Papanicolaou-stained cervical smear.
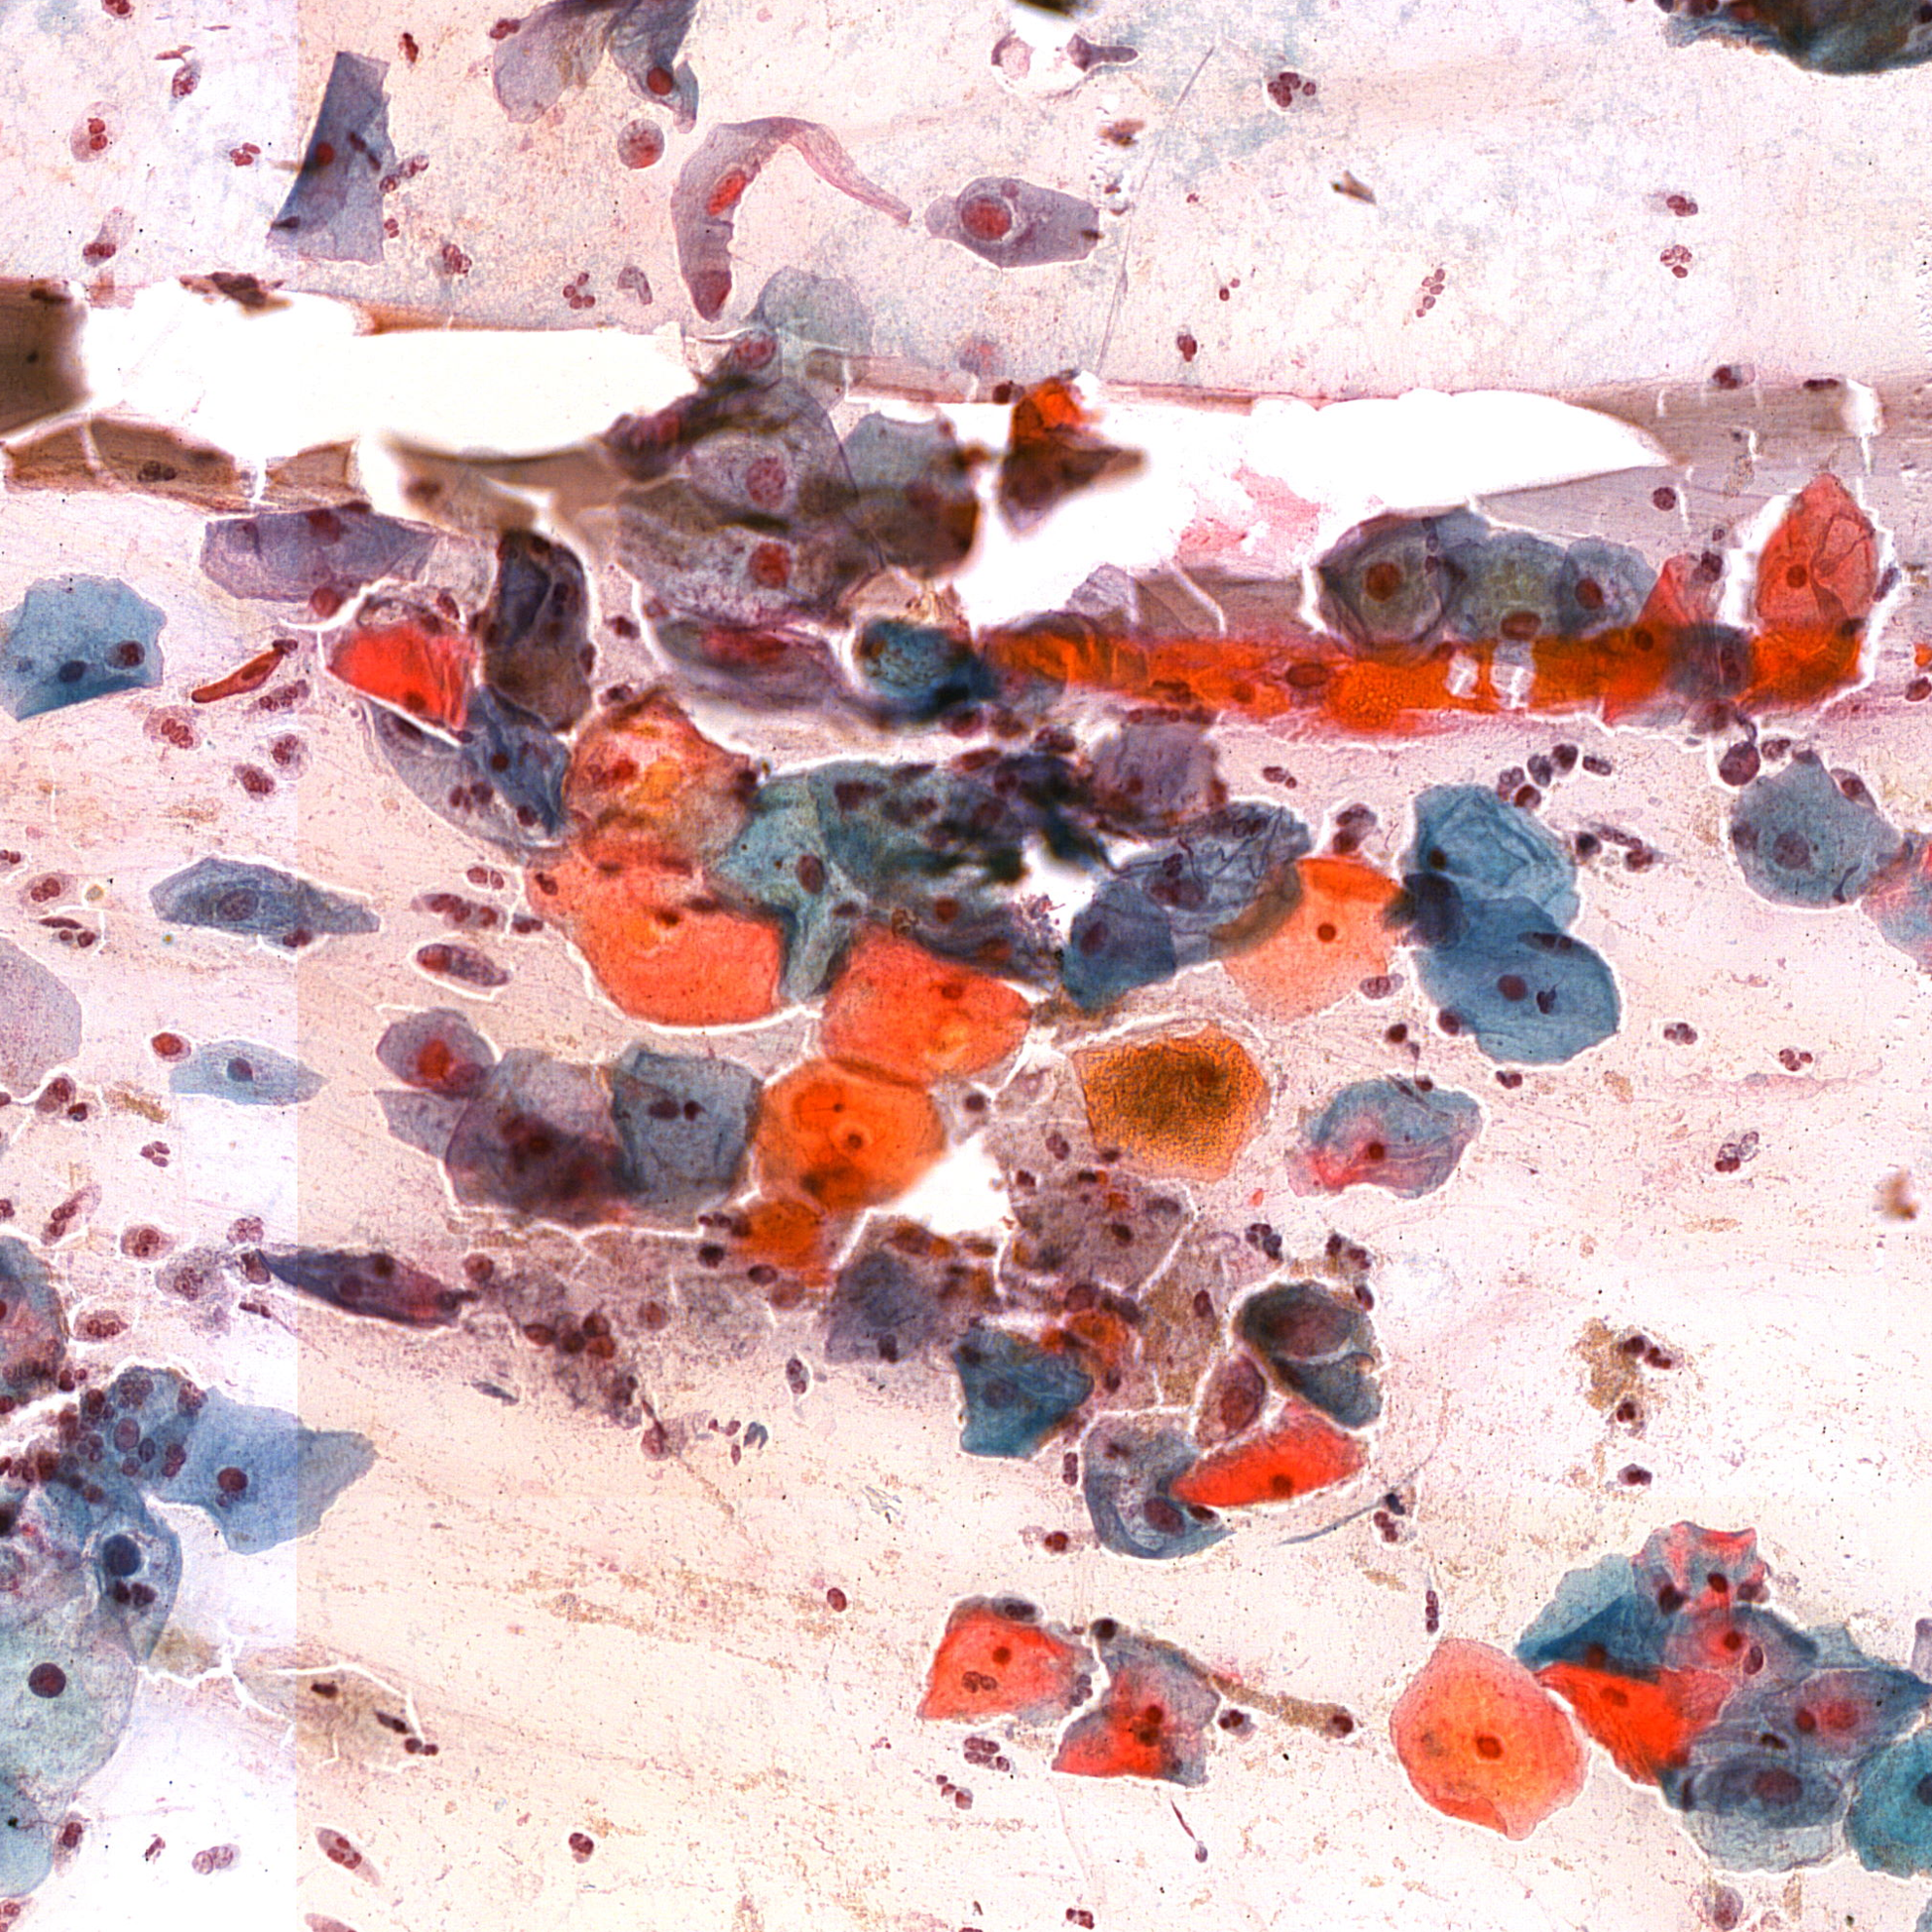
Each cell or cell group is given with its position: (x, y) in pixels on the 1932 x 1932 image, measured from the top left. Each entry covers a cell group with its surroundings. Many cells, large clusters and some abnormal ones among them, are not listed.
- (1797, 600): normal cells (NILM)
- (85, 647): normal cells (NILM)
- (419, 672): normal cells (NILM)
- (242, 906): normal cells (NILM)
- (1444, 924): normal cells (NILM)
- (619, 1096): normal cells (NILM)
- (251, 1476): normal cells (NILM)
- (64, 1500): abnormal cells (epithelial cell abnormality)
- (1896, 1814): normal cells (NILM)